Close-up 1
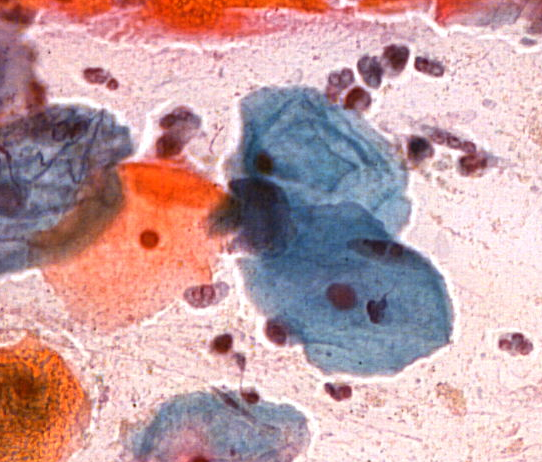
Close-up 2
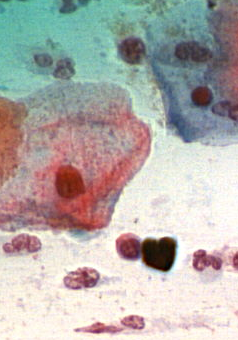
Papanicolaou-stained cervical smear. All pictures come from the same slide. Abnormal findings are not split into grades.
Close-up 1: negative for intraepithelial lesion or malignancy (NILM)
Close-up 2: negative for intraepithelial lesion or malignancy (NILM)